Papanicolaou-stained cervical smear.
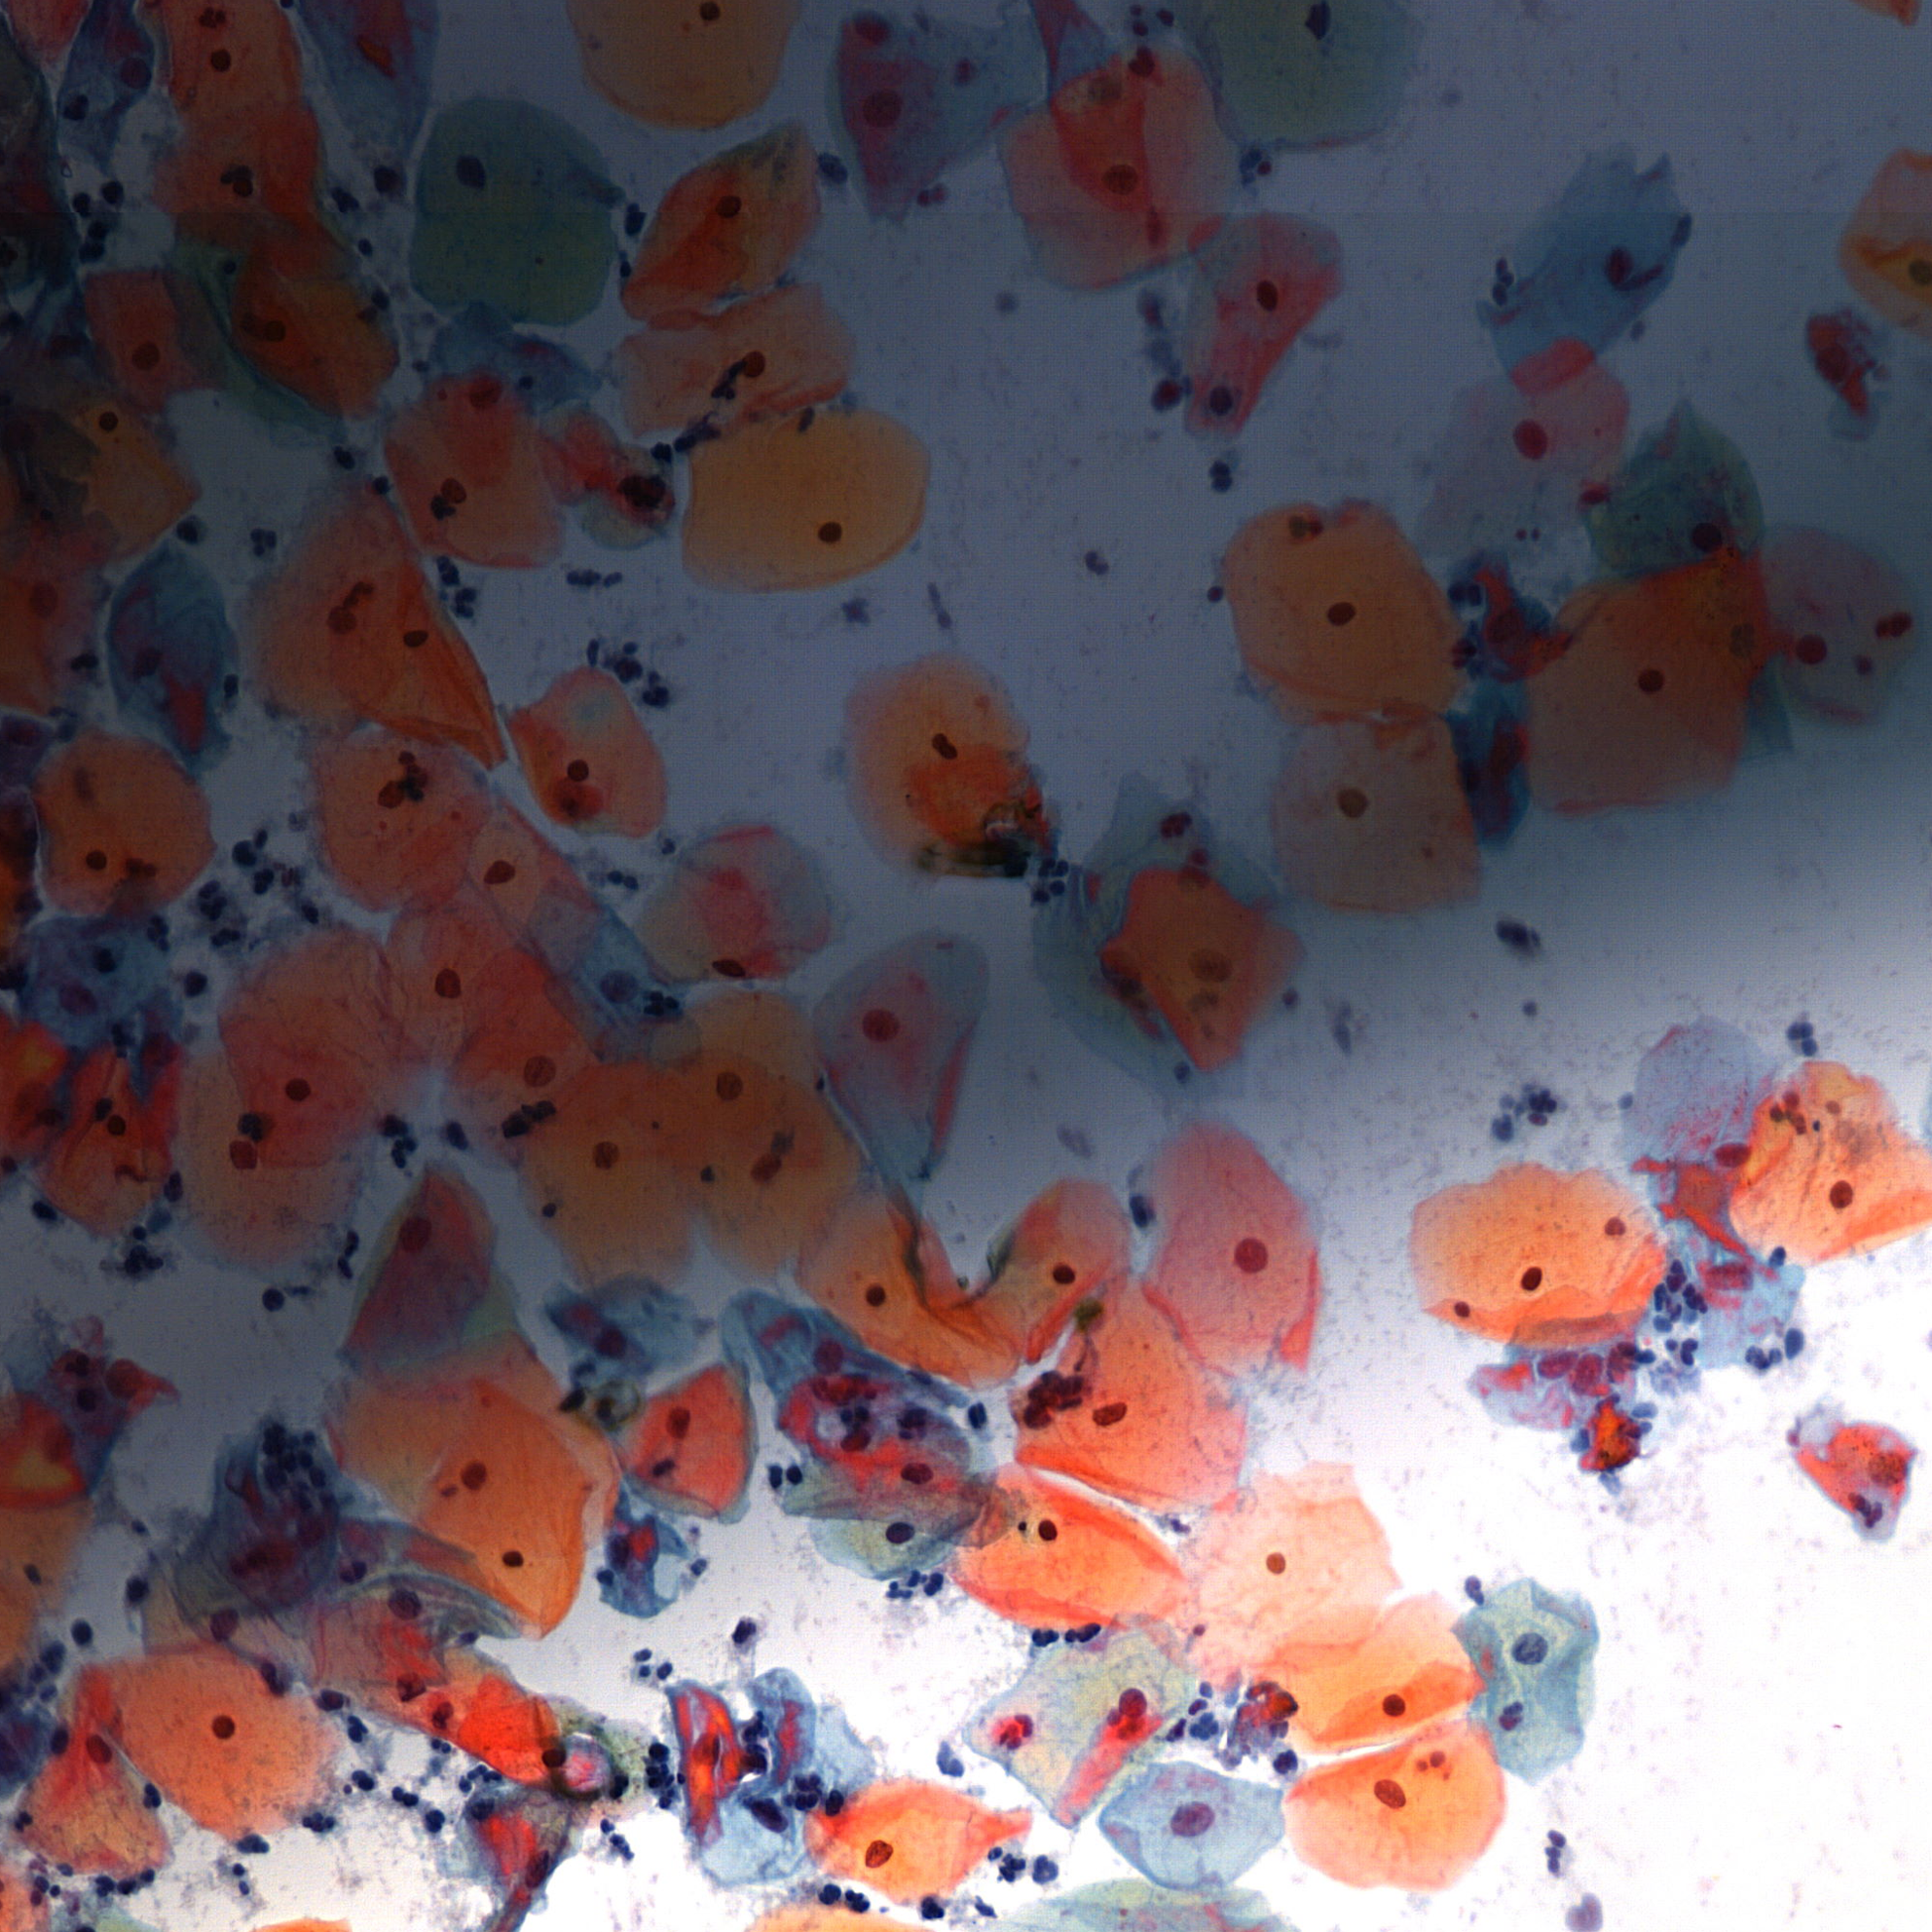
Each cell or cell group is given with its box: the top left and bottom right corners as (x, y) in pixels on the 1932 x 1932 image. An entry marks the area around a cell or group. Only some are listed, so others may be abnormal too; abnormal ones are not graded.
Negative for intraepithelial lesion or malignancy (NILM): (728, 1346), (1121, 1667); (1362, 1493), (1692, 1861)